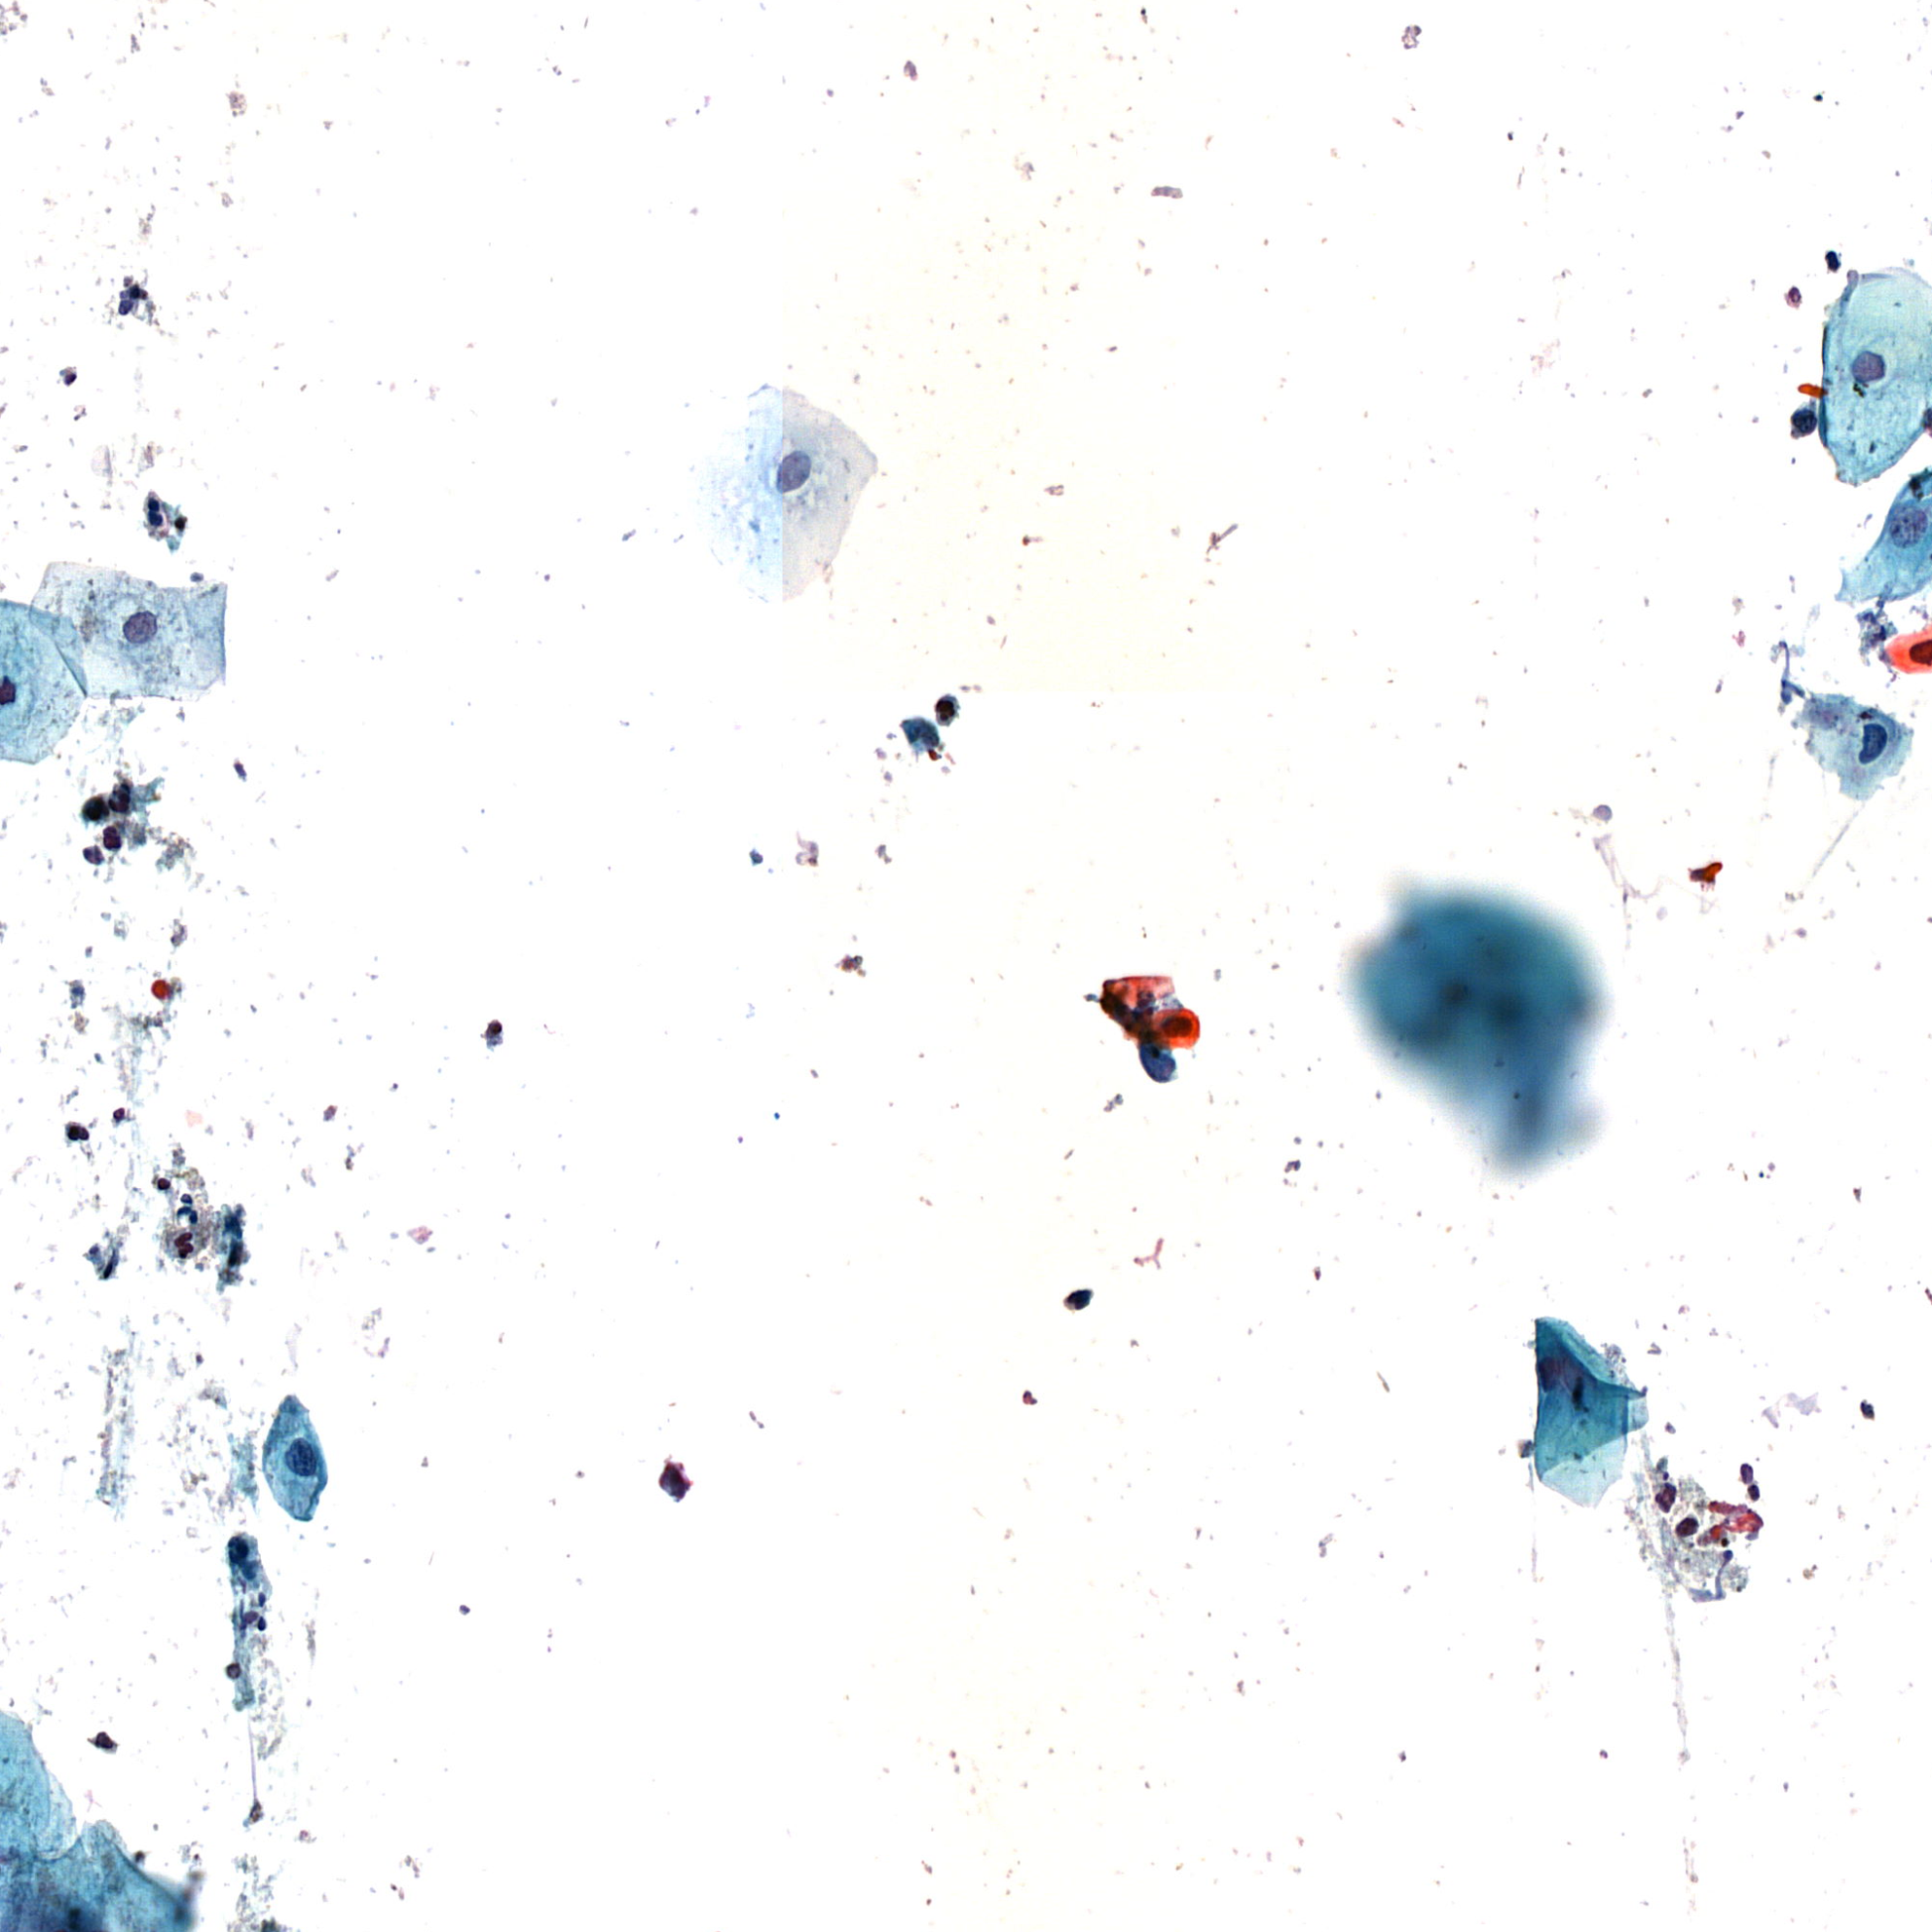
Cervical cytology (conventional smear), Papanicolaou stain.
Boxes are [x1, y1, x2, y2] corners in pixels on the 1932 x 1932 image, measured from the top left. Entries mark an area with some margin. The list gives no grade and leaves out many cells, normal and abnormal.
Abnormal cells (epithelial cell abnormality): [1765, 409, 1932, 690]; [1714, 610, 1932, 890]